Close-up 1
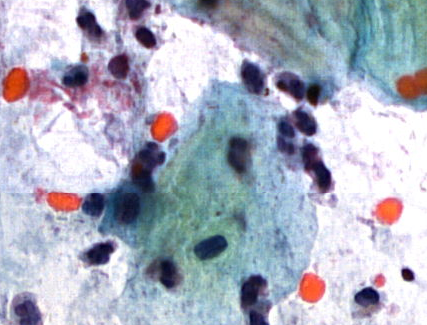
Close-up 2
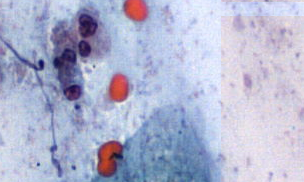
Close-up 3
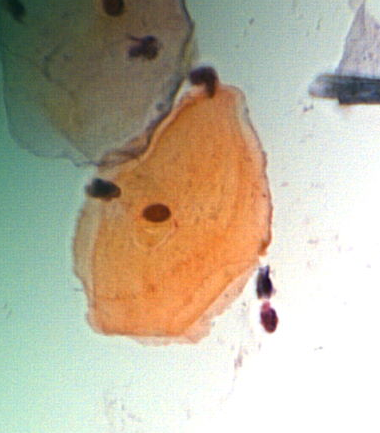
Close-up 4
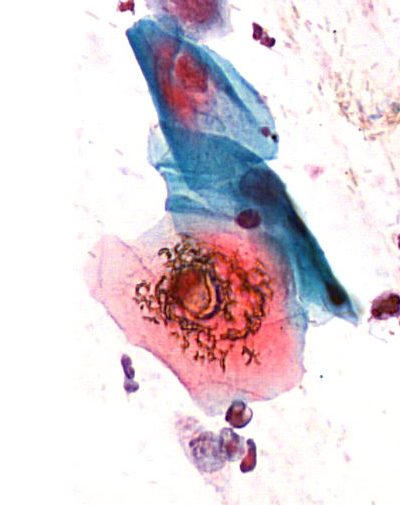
Cervical cytology (conventional smear), Papanicolaou stain.
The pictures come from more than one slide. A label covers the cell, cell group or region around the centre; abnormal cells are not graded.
Close-up 1: normal, NILM
Close-up 2: unsuitable for assessment
Close-up 3: normal, NILM
Close-up 4: normal, NILM